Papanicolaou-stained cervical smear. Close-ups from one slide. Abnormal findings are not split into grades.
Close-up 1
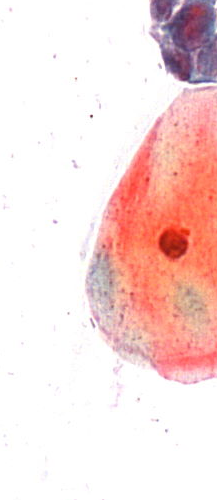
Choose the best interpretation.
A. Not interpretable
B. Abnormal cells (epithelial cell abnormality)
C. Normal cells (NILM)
C. Normal cells (NILM)
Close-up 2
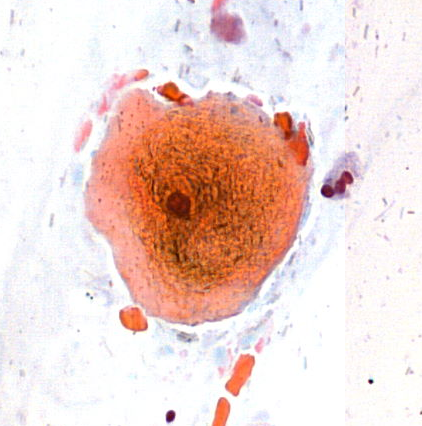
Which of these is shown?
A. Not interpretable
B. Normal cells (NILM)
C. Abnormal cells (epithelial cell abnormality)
B. Normal cells (NILM)